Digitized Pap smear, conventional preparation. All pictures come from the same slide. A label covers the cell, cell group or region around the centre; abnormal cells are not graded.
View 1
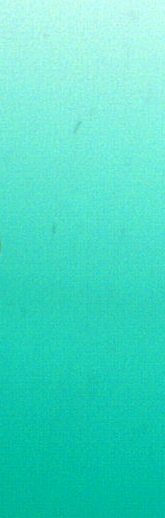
Interpretation: not suitable for evaluation.
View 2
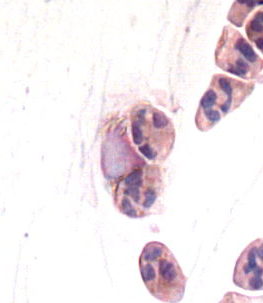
Seen here: not suitable for evaluation.
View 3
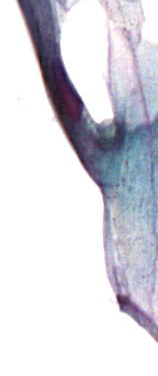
Not suitable for evaluation.
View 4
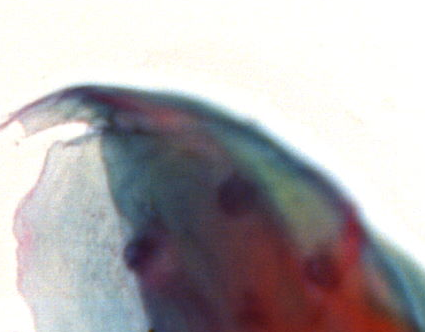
Read as no epithelial abnormality (NILM).
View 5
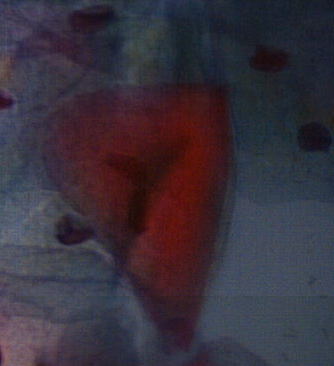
Interpretation: not suitable for evaluation.
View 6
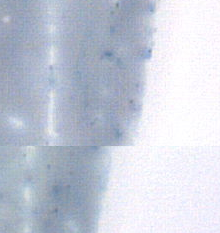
Classified as not suitable for evaluation.